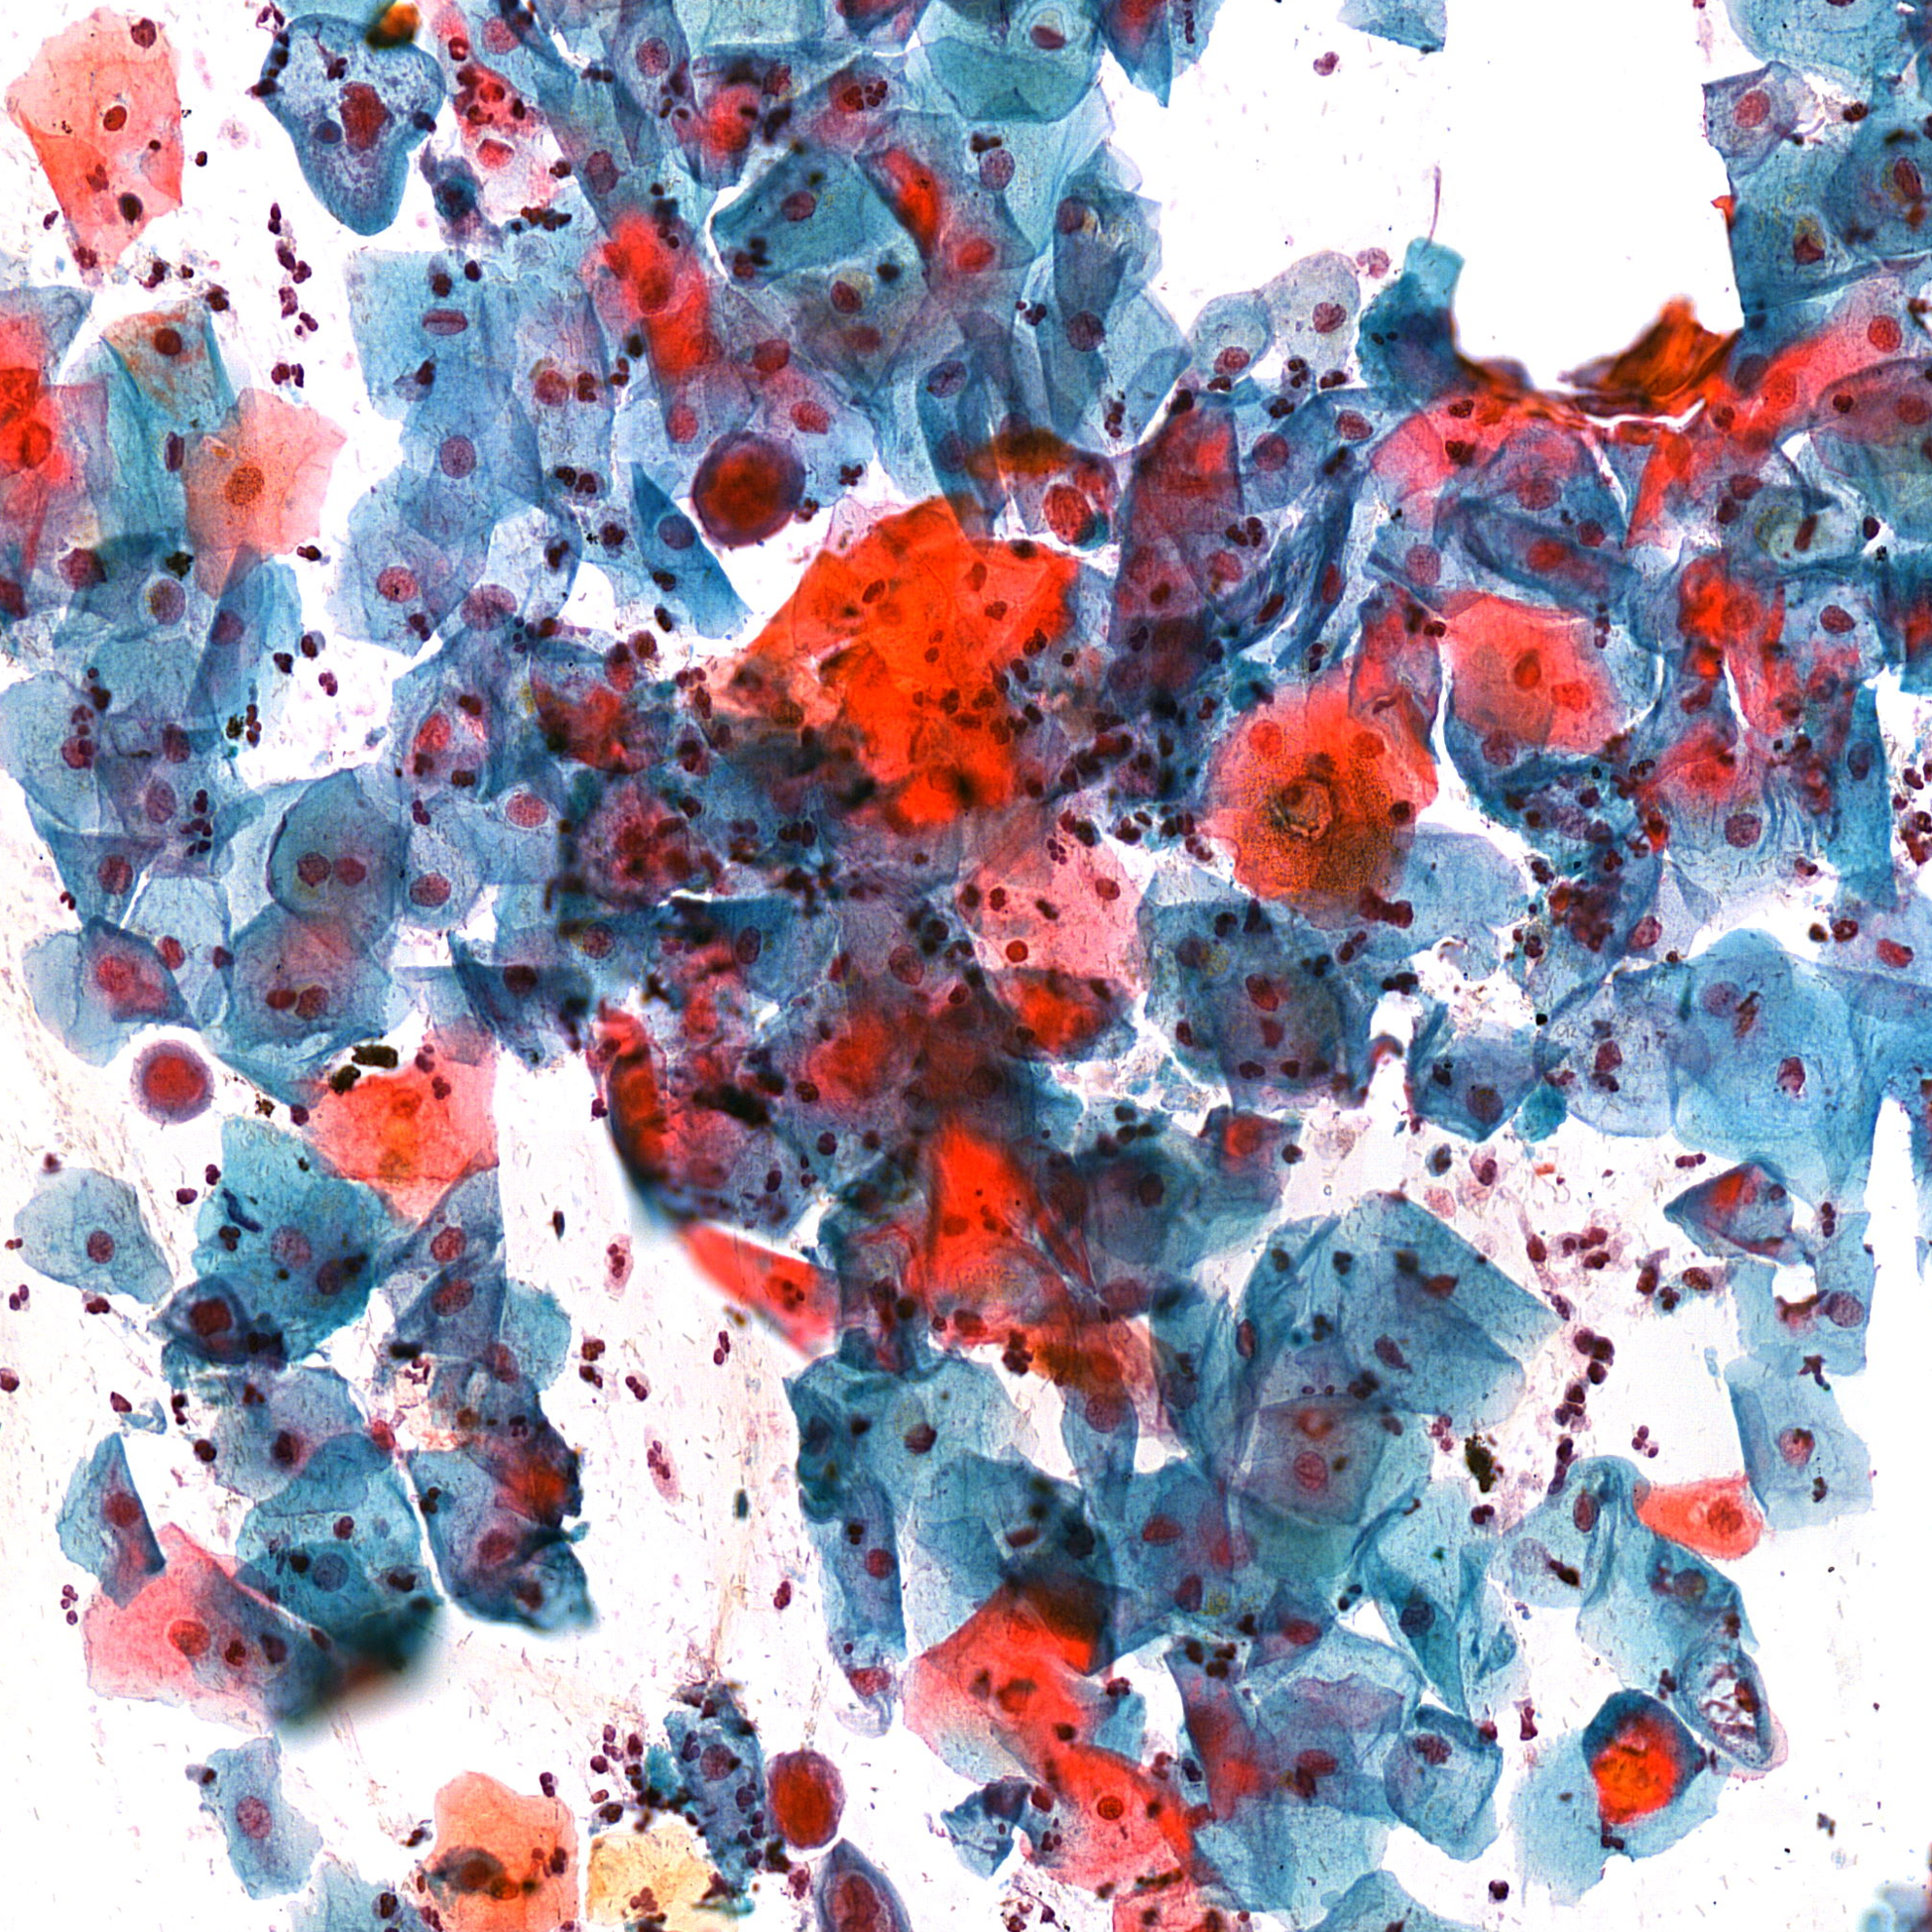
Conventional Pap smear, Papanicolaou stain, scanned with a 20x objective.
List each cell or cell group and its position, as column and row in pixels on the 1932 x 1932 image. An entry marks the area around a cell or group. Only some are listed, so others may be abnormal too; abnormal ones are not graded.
Normal, NILM at column 1804, row 41
Normal, NILM at column 353, row 159
Normal, NILM at column 120, row 179
Normal, NILM at column 651, row 288
Normal, NILM at column 1329, row 411
Normal, NILM at column 1470, row 423
Normal, NILM at column 963, row 460
Normal, NILM at column 677, row 869
Normal, NILM at column 1398, row 1308
Normal, NILM at column 490, row 1333
Normal, NILM at column 83, row 1514
Normal, NILM at column 159, row 1638
Normal, NILM at column 699, row 1765
Normal, NILM at column 664, row 1885